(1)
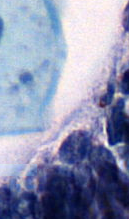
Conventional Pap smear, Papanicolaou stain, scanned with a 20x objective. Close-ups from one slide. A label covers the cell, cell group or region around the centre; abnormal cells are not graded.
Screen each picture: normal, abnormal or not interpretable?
Epithelial cell abnormality.
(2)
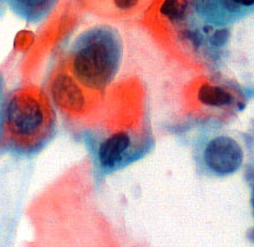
Interpretation: epithelial cell abnormality.